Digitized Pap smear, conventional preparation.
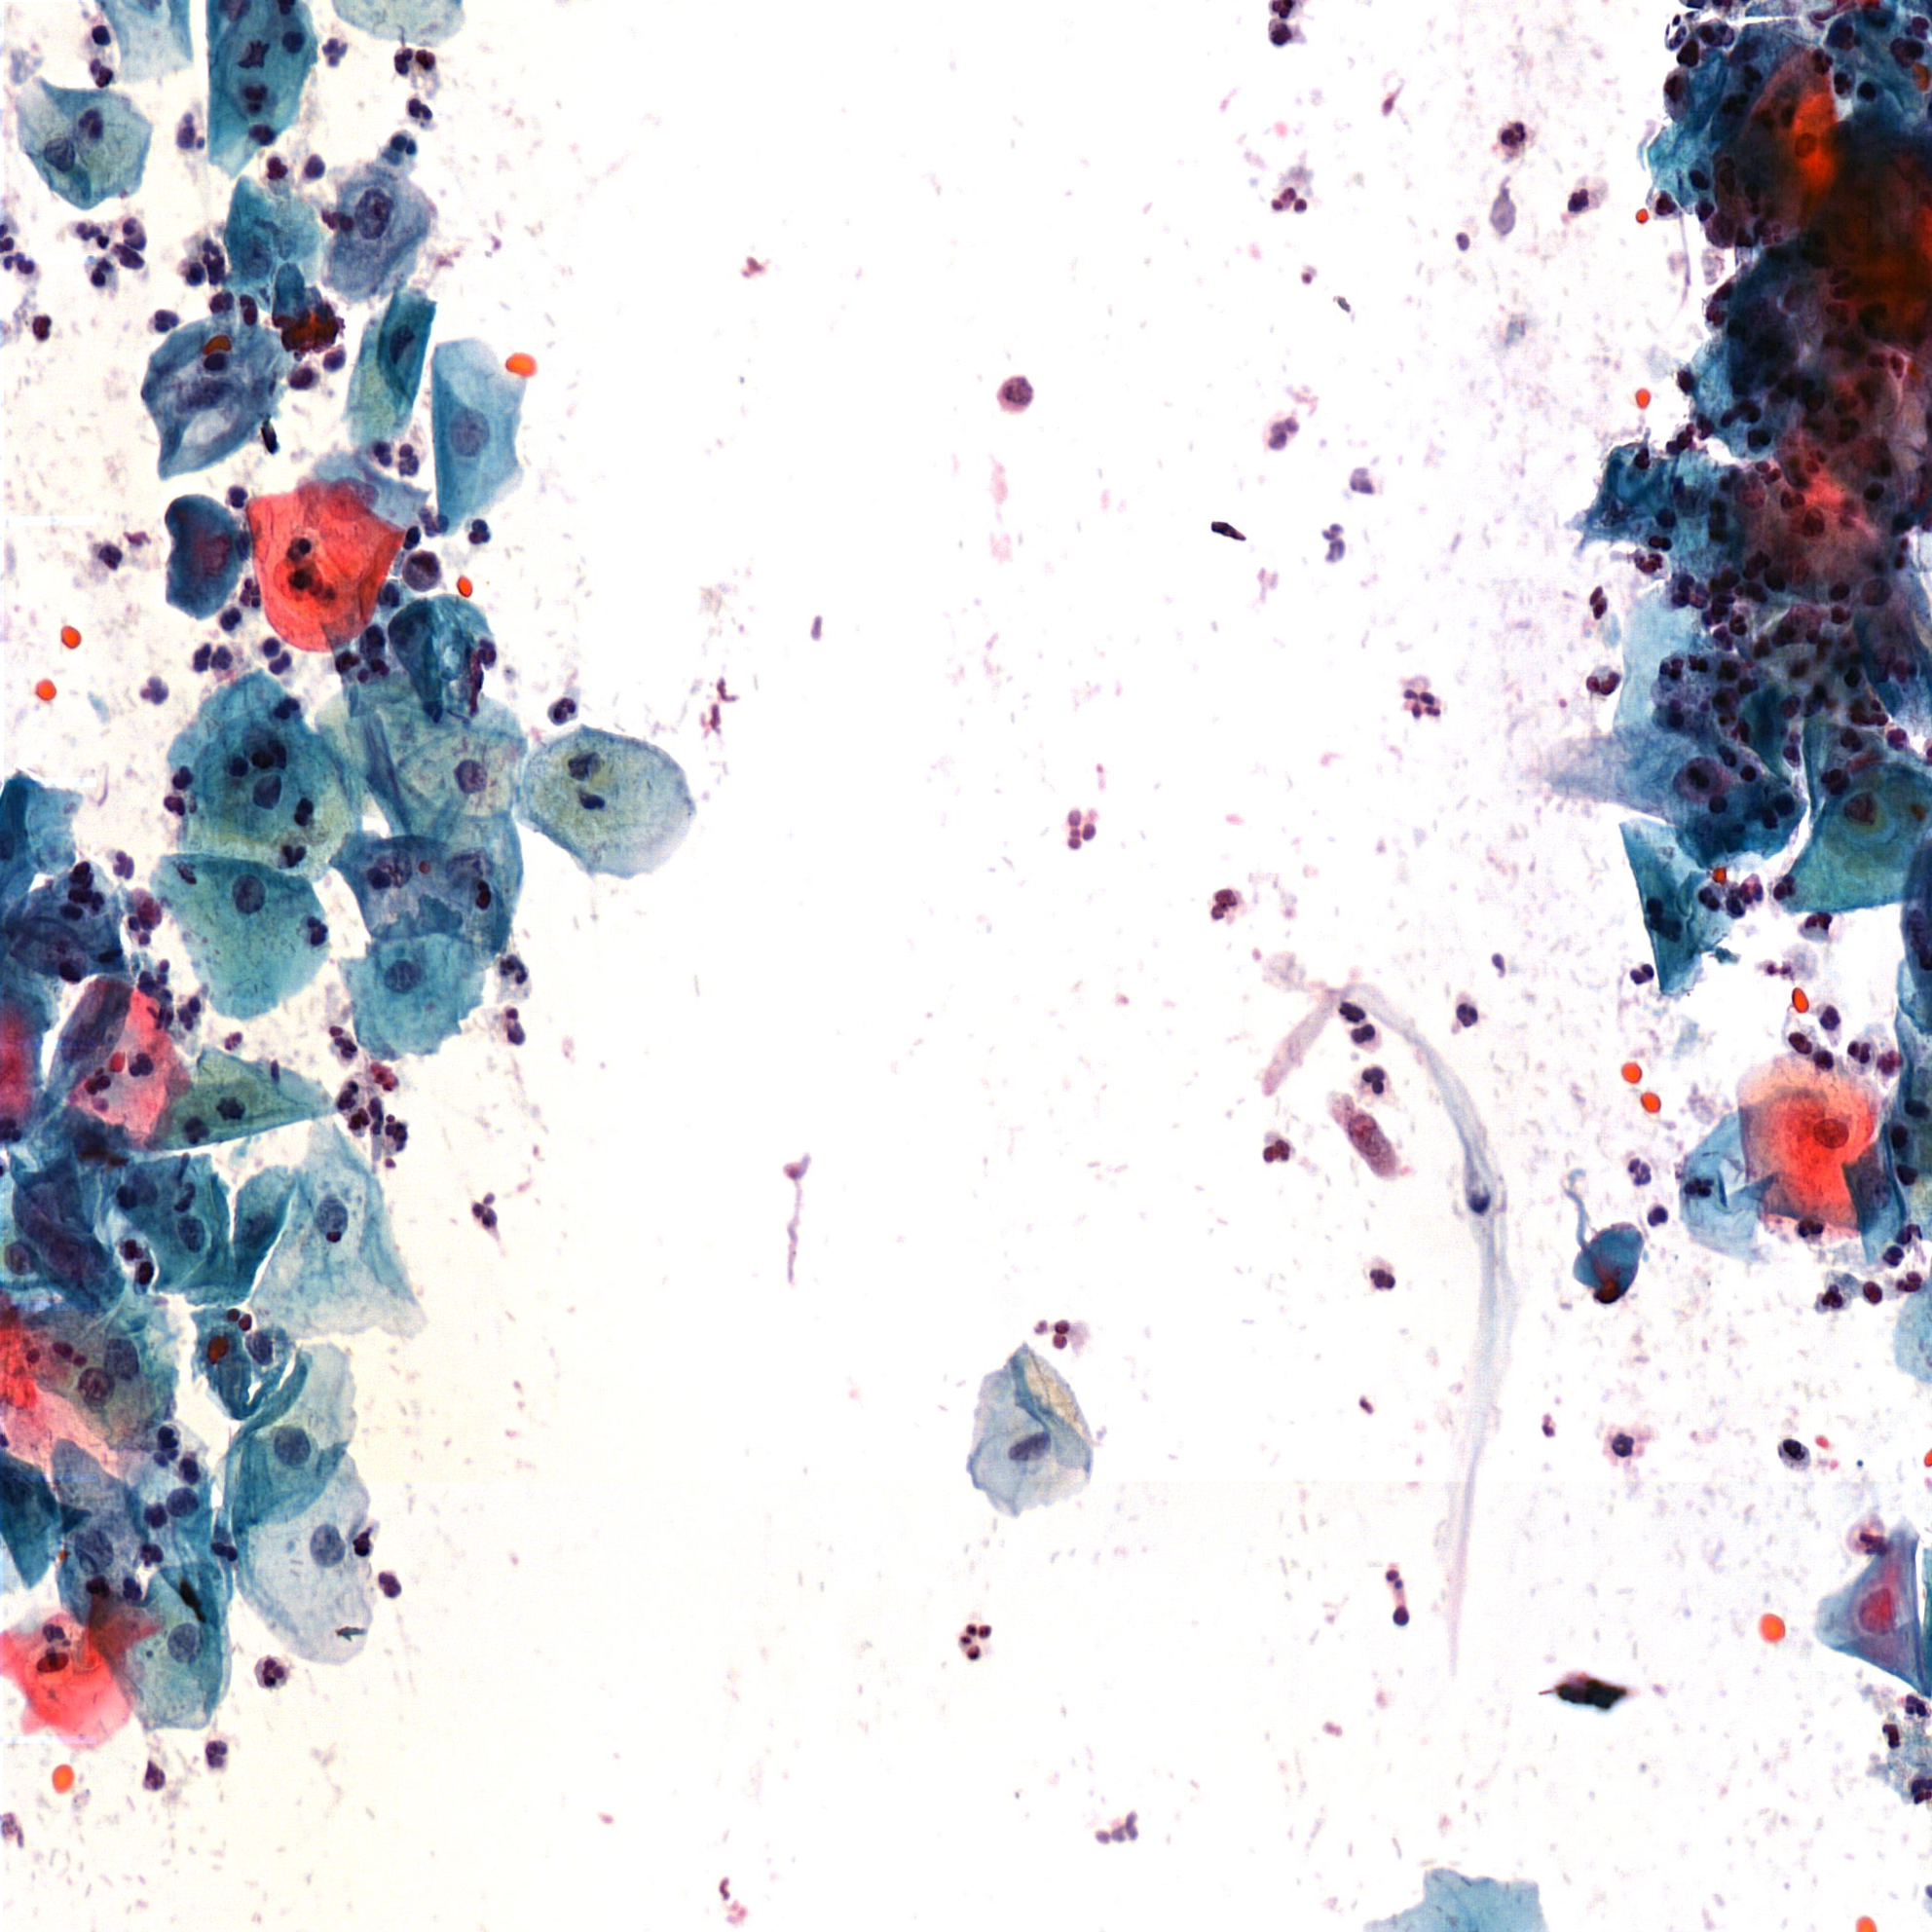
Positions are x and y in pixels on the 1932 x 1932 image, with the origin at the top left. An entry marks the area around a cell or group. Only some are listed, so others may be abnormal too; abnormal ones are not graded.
- x=256, y=83: normal, NILM
- x=1713, y=128: normal, NILM
- x=73, y=131: normal, NILM
- x=1861, y=831: normal, NILM
- x=33, y=851: normal, NILM
- x=1680, y=941: normal, NILM
- x=227, y=1093: normal, NILM
- x=1743, y=1167: normal, NILM
- x=93, y=1343: abnormal cells (epithelial cell abnormality)
- x=1031, y=1432: normal, NILM
- x=1879, y=1610: abnormal cells (epithelial cell abnormality)